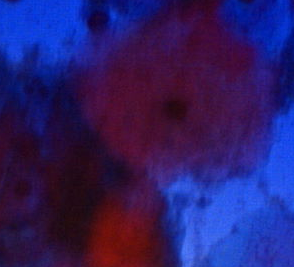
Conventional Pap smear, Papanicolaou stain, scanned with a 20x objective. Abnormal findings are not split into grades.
Not suitable for evaluation.